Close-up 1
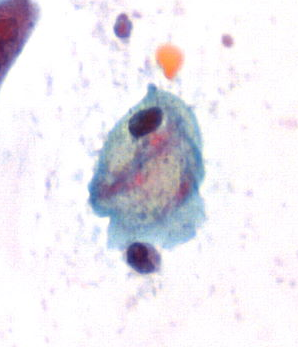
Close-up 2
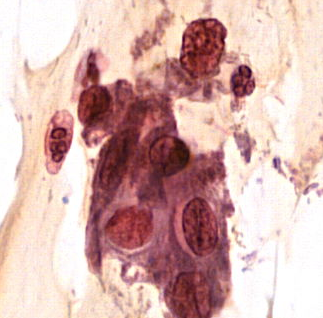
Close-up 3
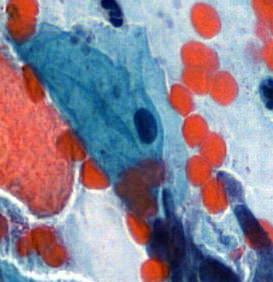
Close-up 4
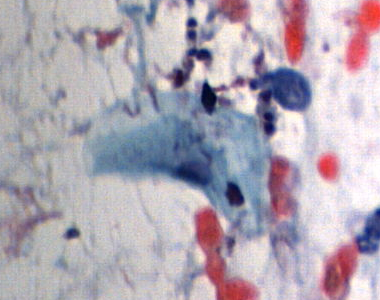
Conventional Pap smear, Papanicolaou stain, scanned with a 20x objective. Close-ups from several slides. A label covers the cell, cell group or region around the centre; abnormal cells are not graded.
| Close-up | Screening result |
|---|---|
| 1 | normal cells (NILM) |
| 2 | epithelial cell abnormality |
| 3 | normal cells (NILM) |
| 4 | not interpretable |